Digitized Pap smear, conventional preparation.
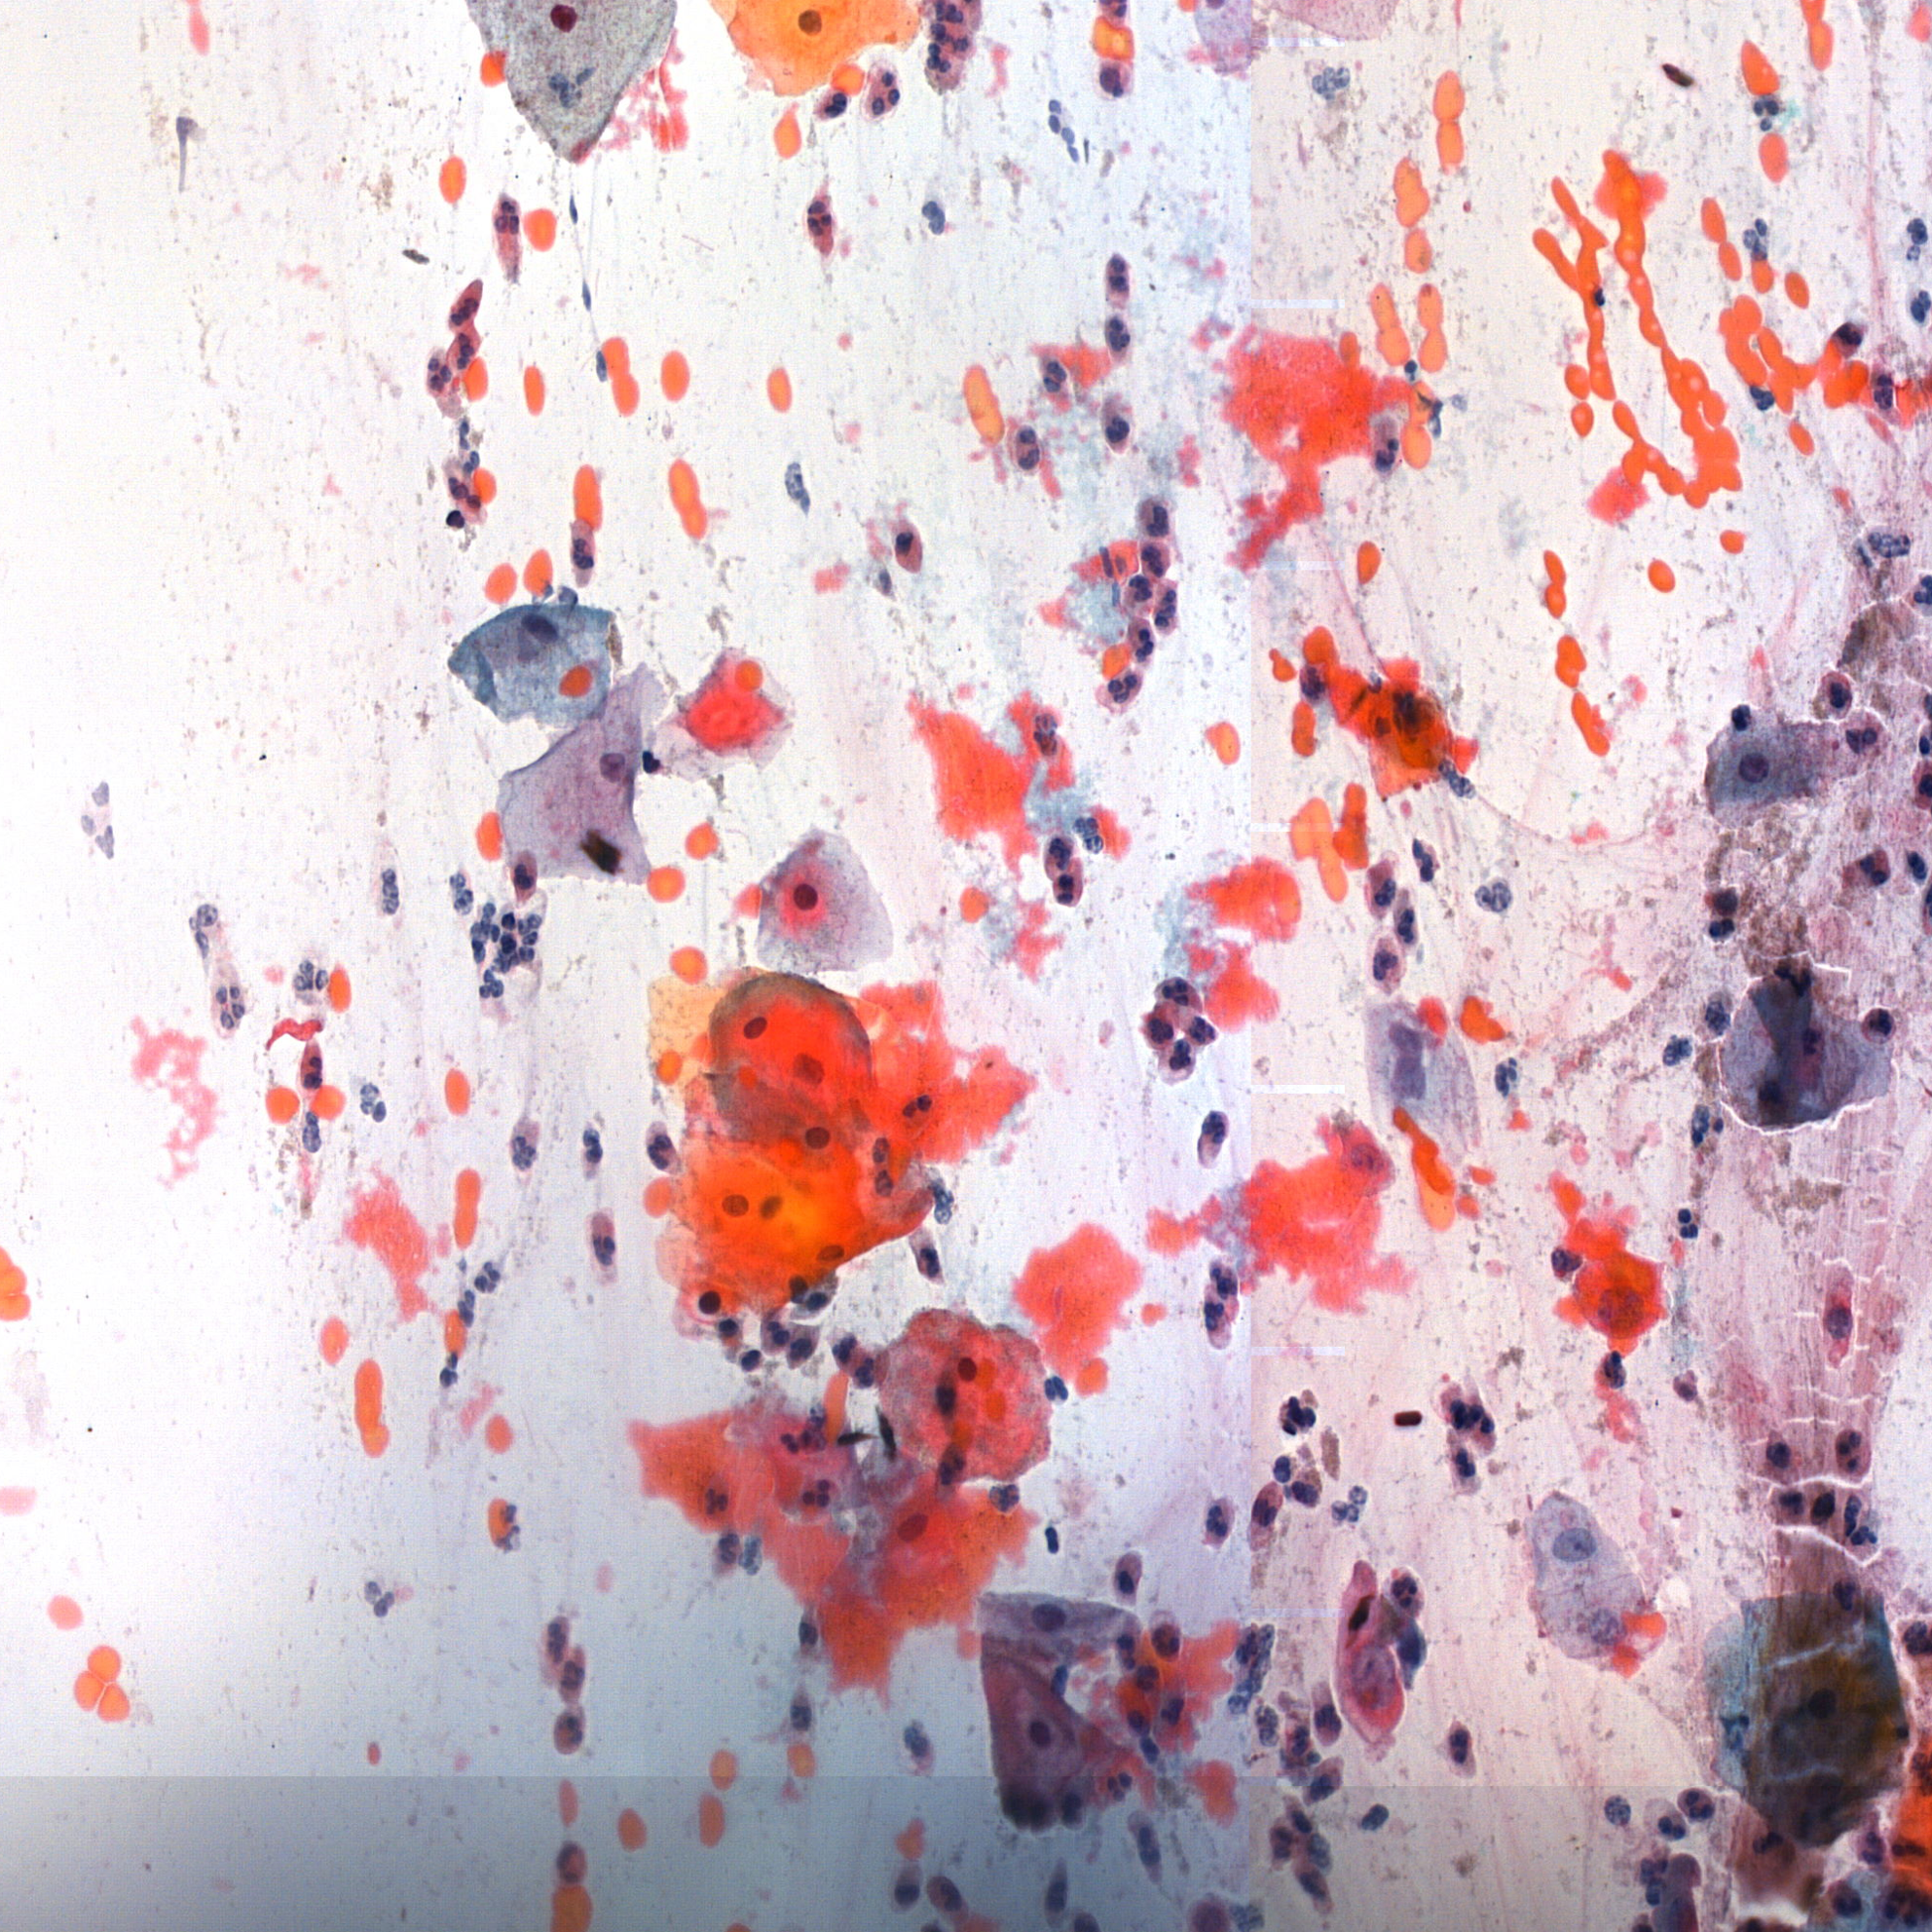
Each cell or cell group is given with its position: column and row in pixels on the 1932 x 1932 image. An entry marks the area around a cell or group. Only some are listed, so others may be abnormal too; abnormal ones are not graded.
Abnormal epithelial cells: column 1430, row 1093; column 1616, row 1283
Normal, NILM: column 838, row 50; column 839, row 1138